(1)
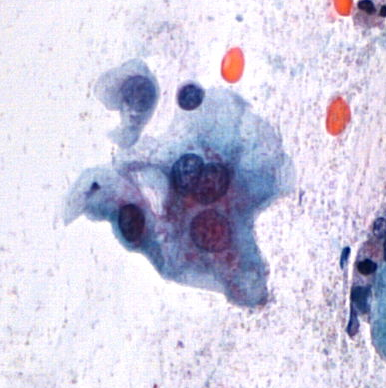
Digitized Pap smear, conventional preparation.
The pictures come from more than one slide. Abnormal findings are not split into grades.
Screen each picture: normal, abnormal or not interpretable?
Read as abnormal cells (epithelial cell abnormality).
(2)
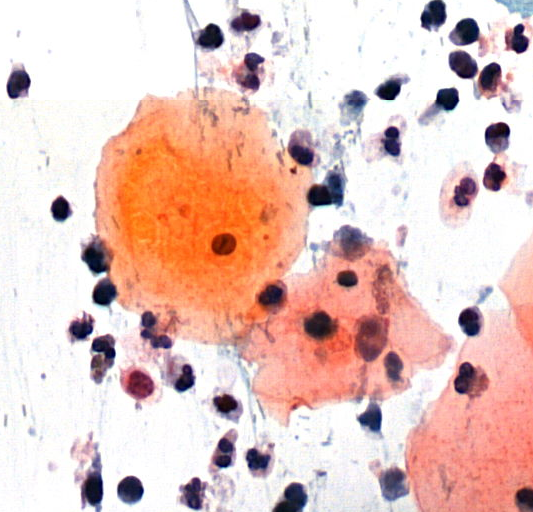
Negative for intraepithelial lesion or malignancy (NILM).
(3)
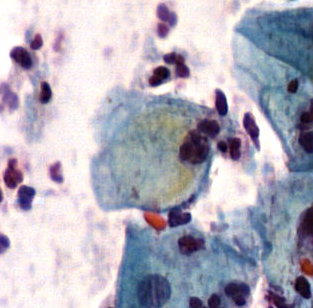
Classified as negative for intraepithelial lesion or malignancy (NILM).
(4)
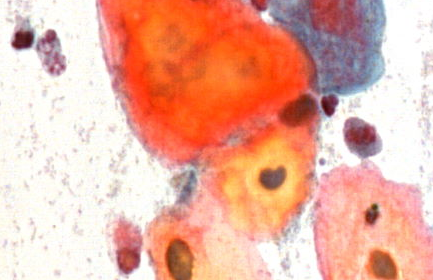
Negative for intraepithelial lesion or malignancy (NILM).